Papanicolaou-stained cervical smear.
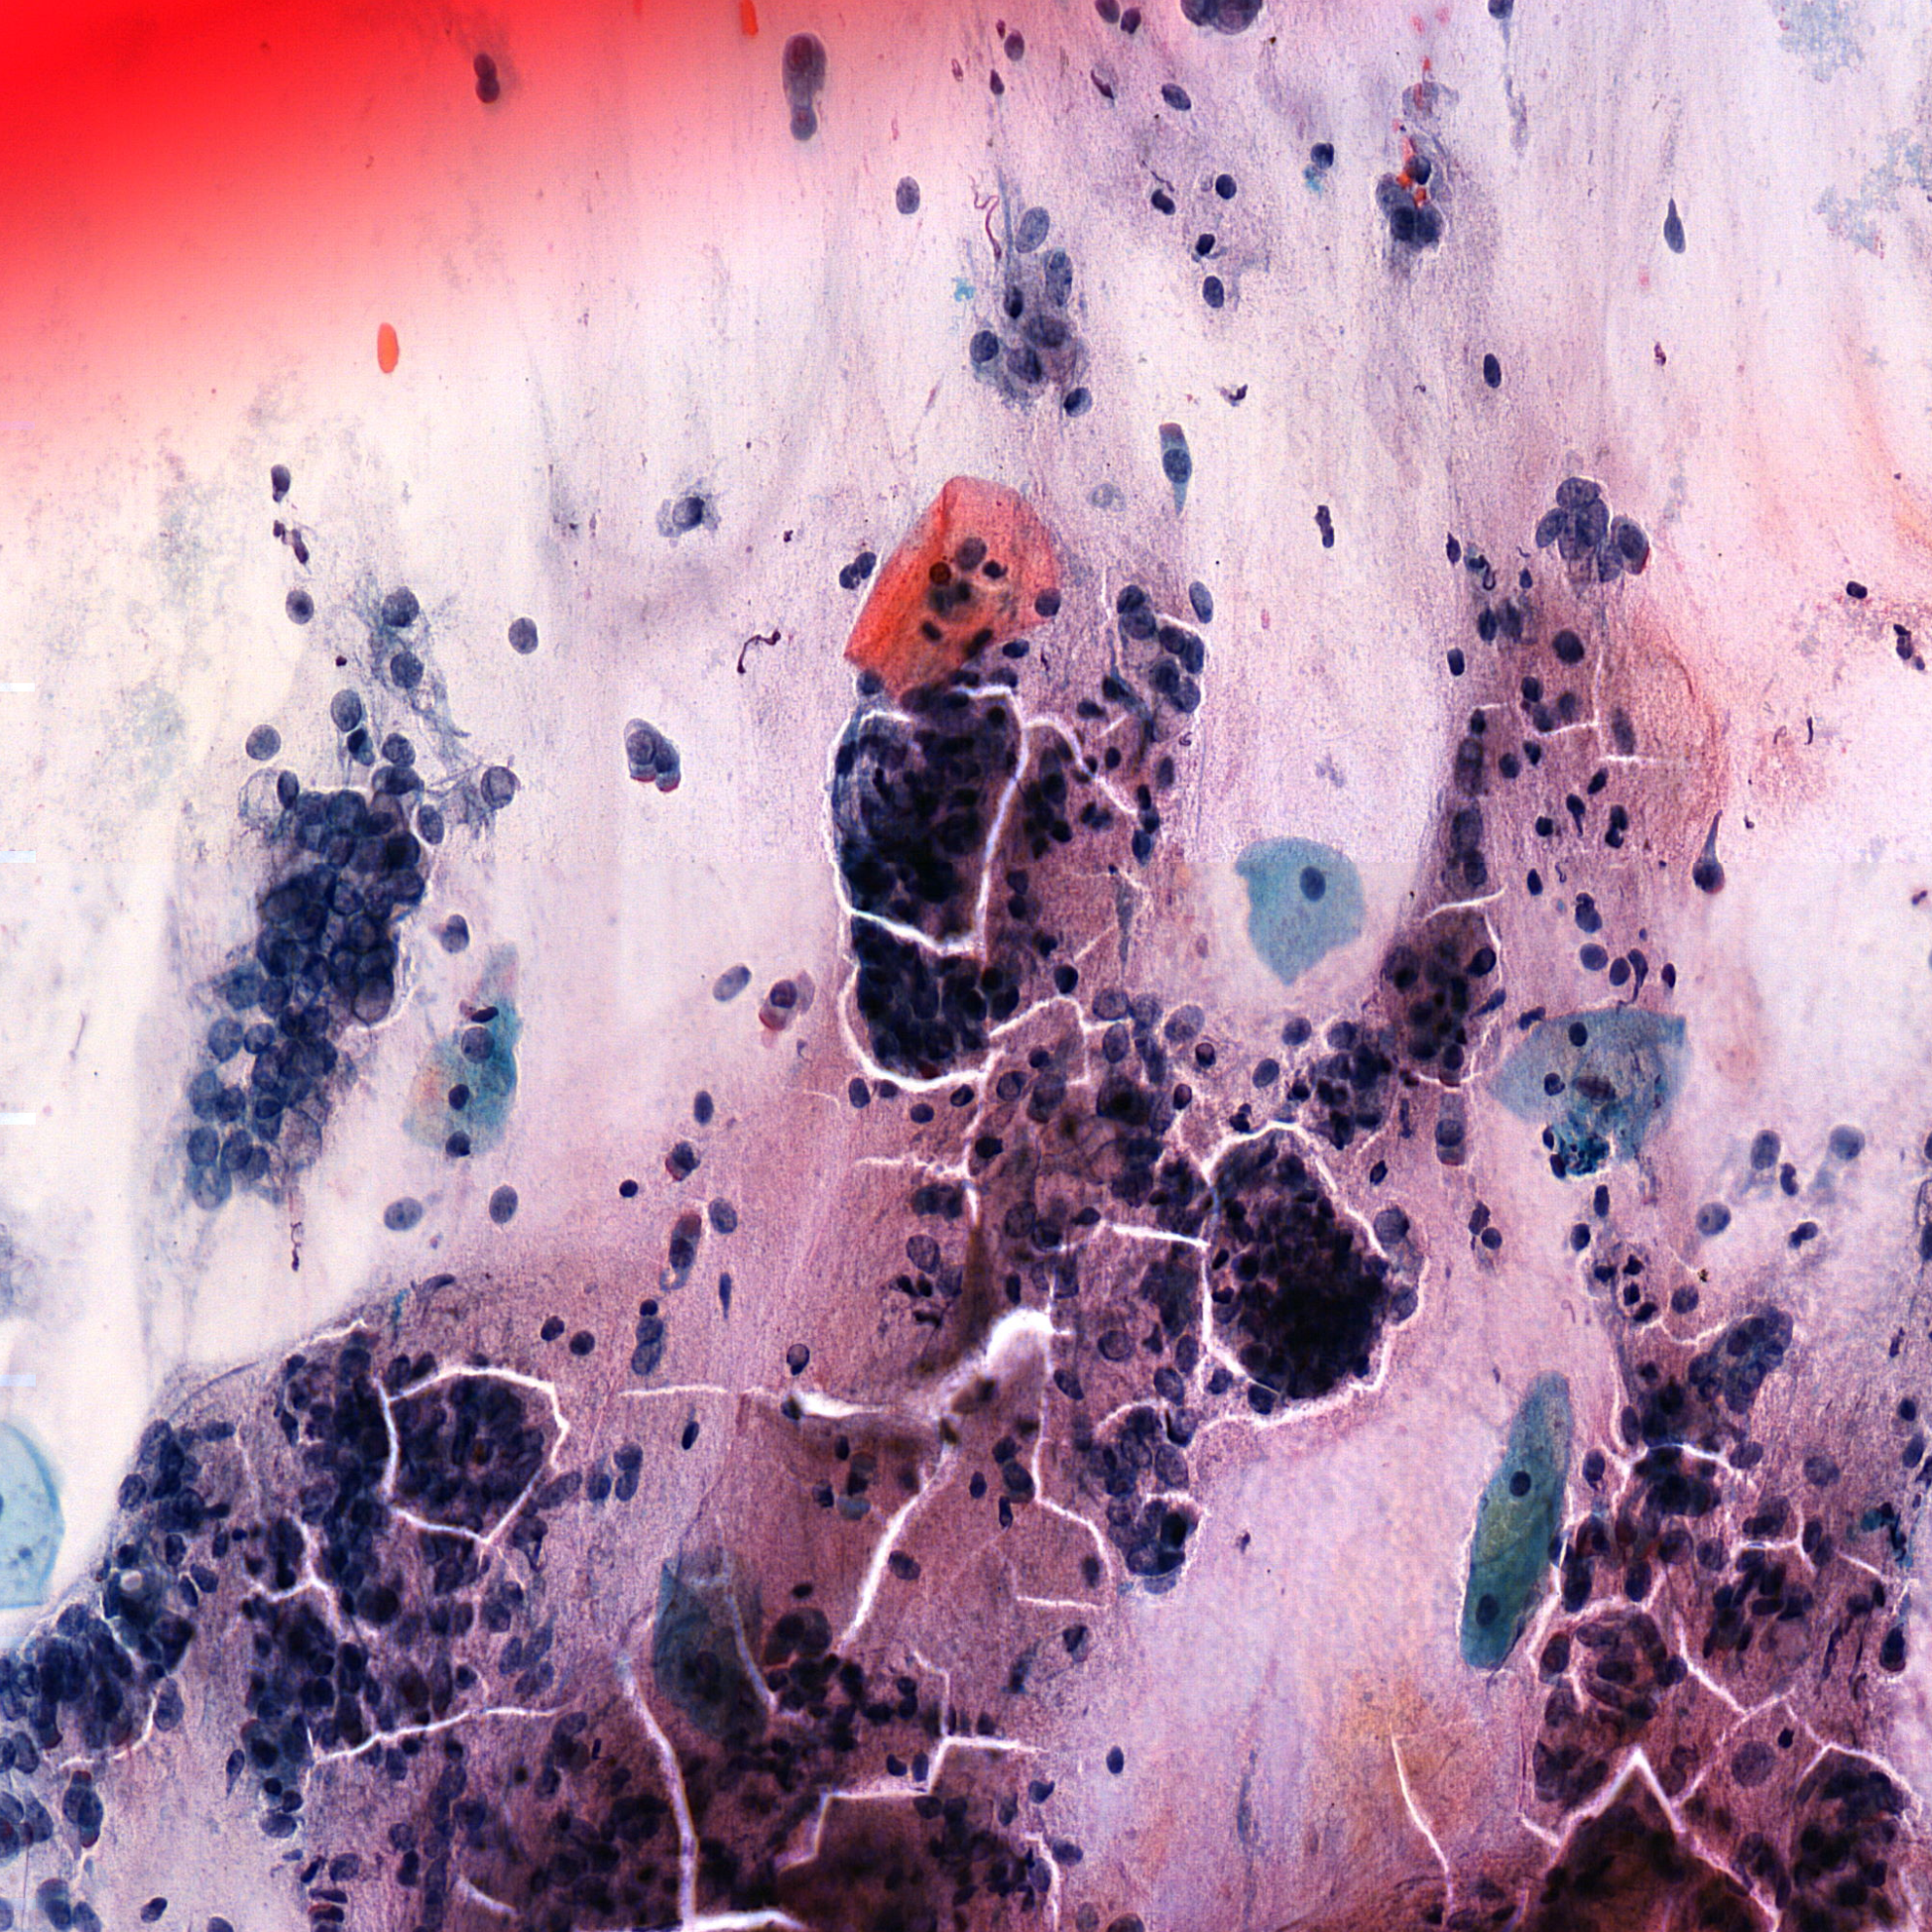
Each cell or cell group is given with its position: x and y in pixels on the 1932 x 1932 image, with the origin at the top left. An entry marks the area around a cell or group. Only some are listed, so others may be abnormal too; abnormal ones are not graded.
- x=870, y=15: normal cells (NILM)
- x=961, y=633: normal cells (NILM)
- x=1293, y=899: normal cells (NILM)
- x=1636, y=1051: normal cells (NILM)
- x=1511, y=1529: normal cells (NILM)
- x=13, y=1583: epithelial cell abnormality
- x=56, y=1679: epithelial cell abnormality
- x=431, y=1755: normal cells (NILM)